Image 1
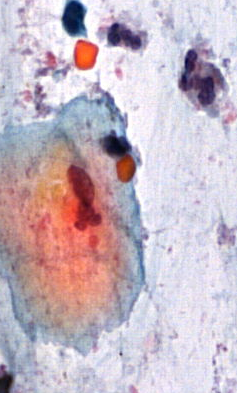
Conventional Pap smear, Papanicolaou stain, scanned with a 20x objective.
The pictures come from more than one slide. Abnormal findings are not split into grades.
Interpretation: no epithelial abnormality (NILM).
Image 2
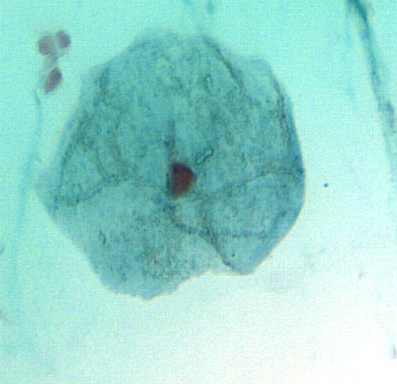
Classified as no epithelial abnormality (NILM).
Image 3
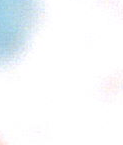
Seen here: not interpretable.